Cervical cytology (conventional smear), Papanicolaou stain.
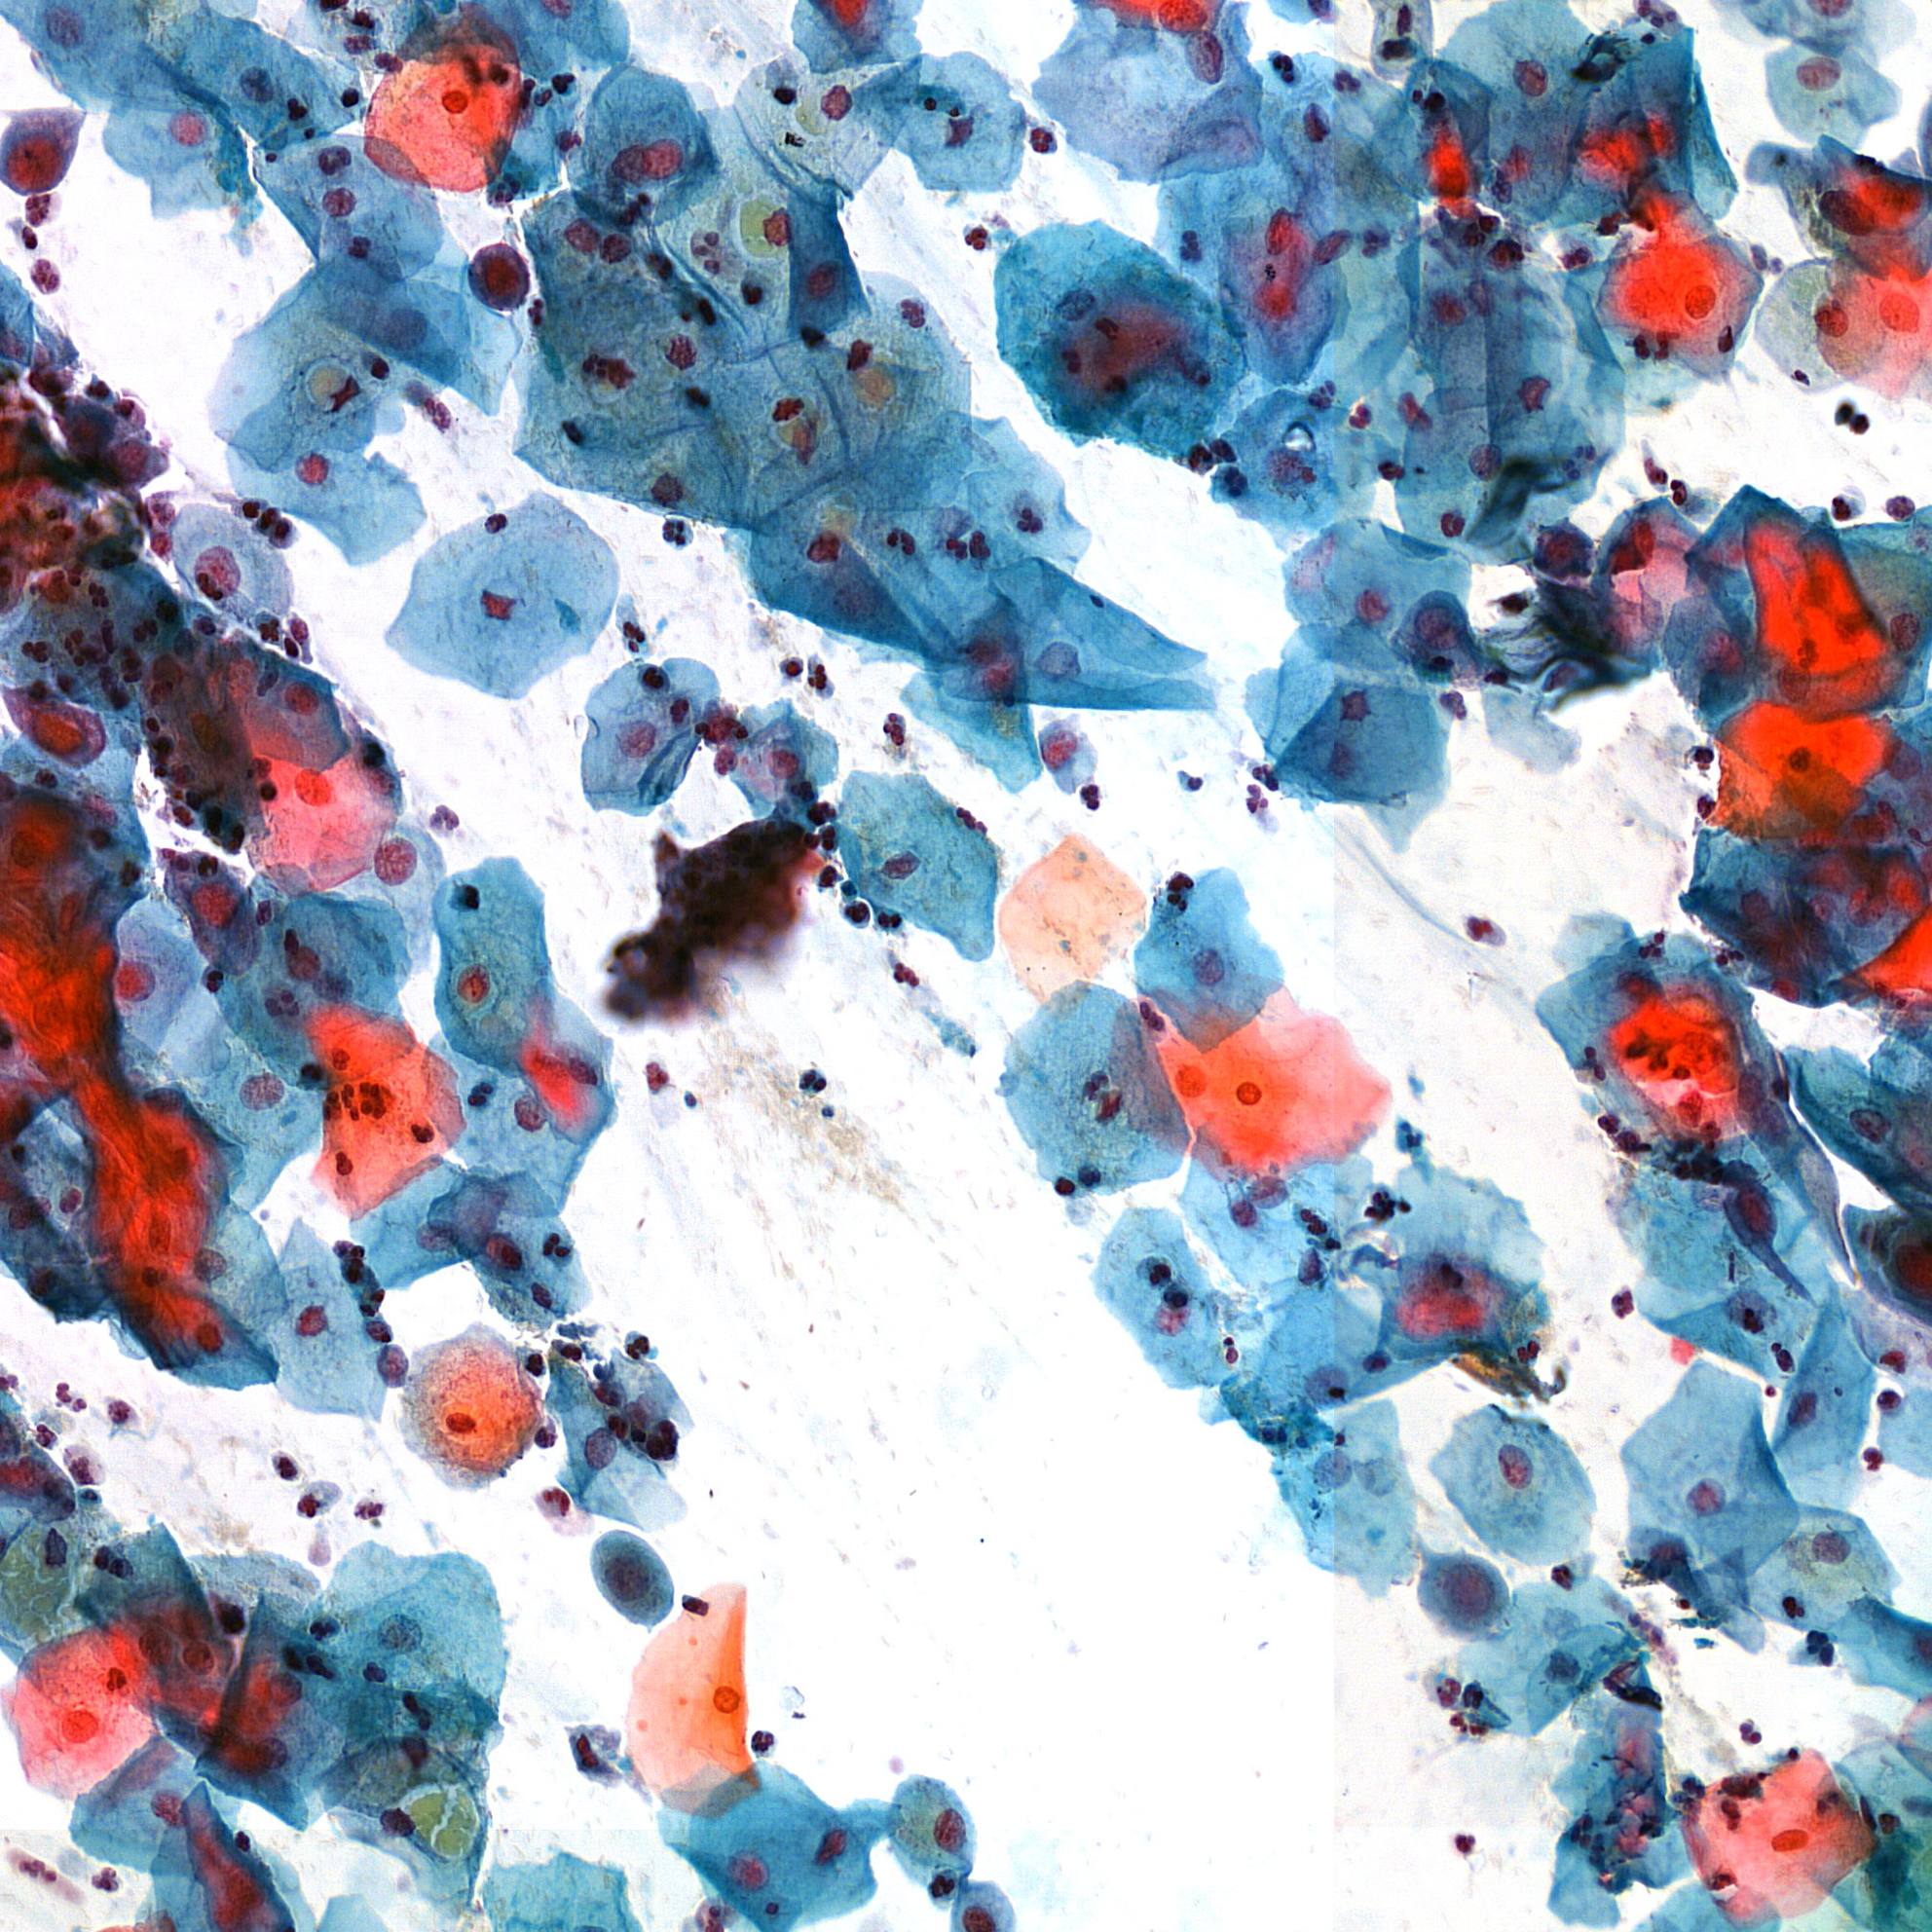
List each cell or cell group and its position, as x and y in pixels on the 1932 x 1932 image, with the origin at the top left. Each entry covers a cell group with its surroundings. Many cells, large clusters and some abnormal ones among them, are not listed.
Abnormal cells (epithelial cell abnormality): x=77, y=440
Negative for intraepithelial lesion or malignancy (NILM): x=504, y=606; x=1206, y=932; x=1702, y=1919